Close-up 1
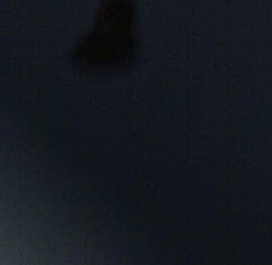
Cervical cytology (conventional smear), Papanicolaou stain.
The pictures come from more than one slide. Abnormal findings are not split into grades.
Seen here: not suitable for evaluation.
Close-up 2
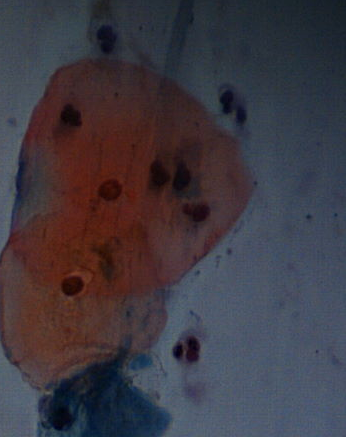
Interpretation: normal cells (NILM).
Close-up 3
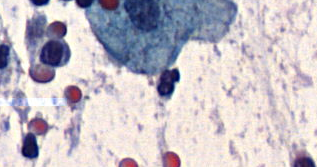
Interpretation: not suitable for evaluation.
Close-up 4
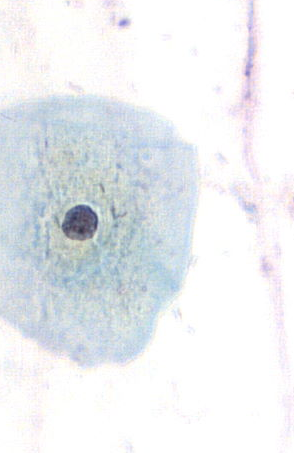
Read as normal cells (NILM).
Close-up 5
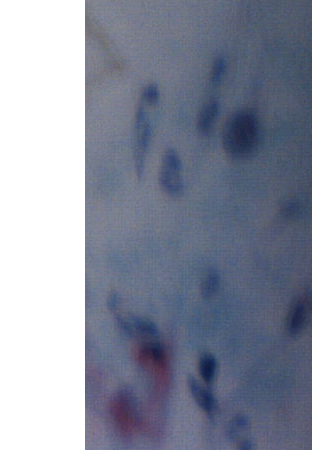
Read as not suitable for evaluation.
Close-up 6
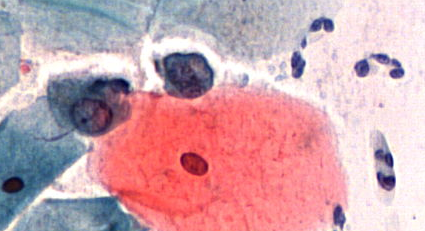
Classified as normal cells (NILM).